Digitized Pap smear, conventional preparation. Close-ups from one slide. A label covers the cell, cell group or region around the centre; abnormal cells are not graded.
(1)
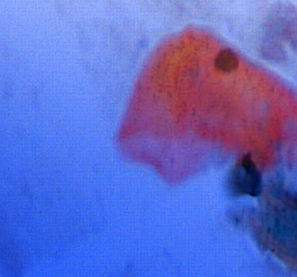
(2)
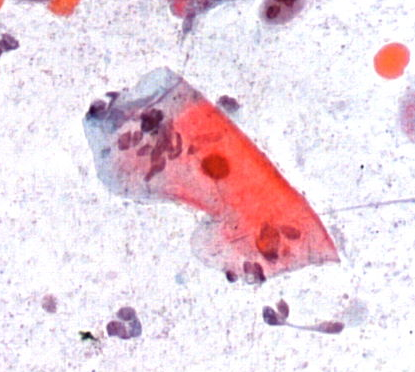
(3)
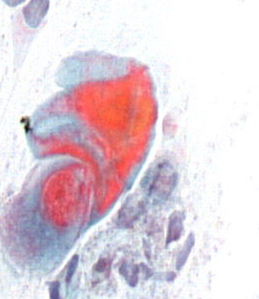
Image 1: normal, NILM
Image 2: normal, NILM
Image 3: epithelial cell abnormality